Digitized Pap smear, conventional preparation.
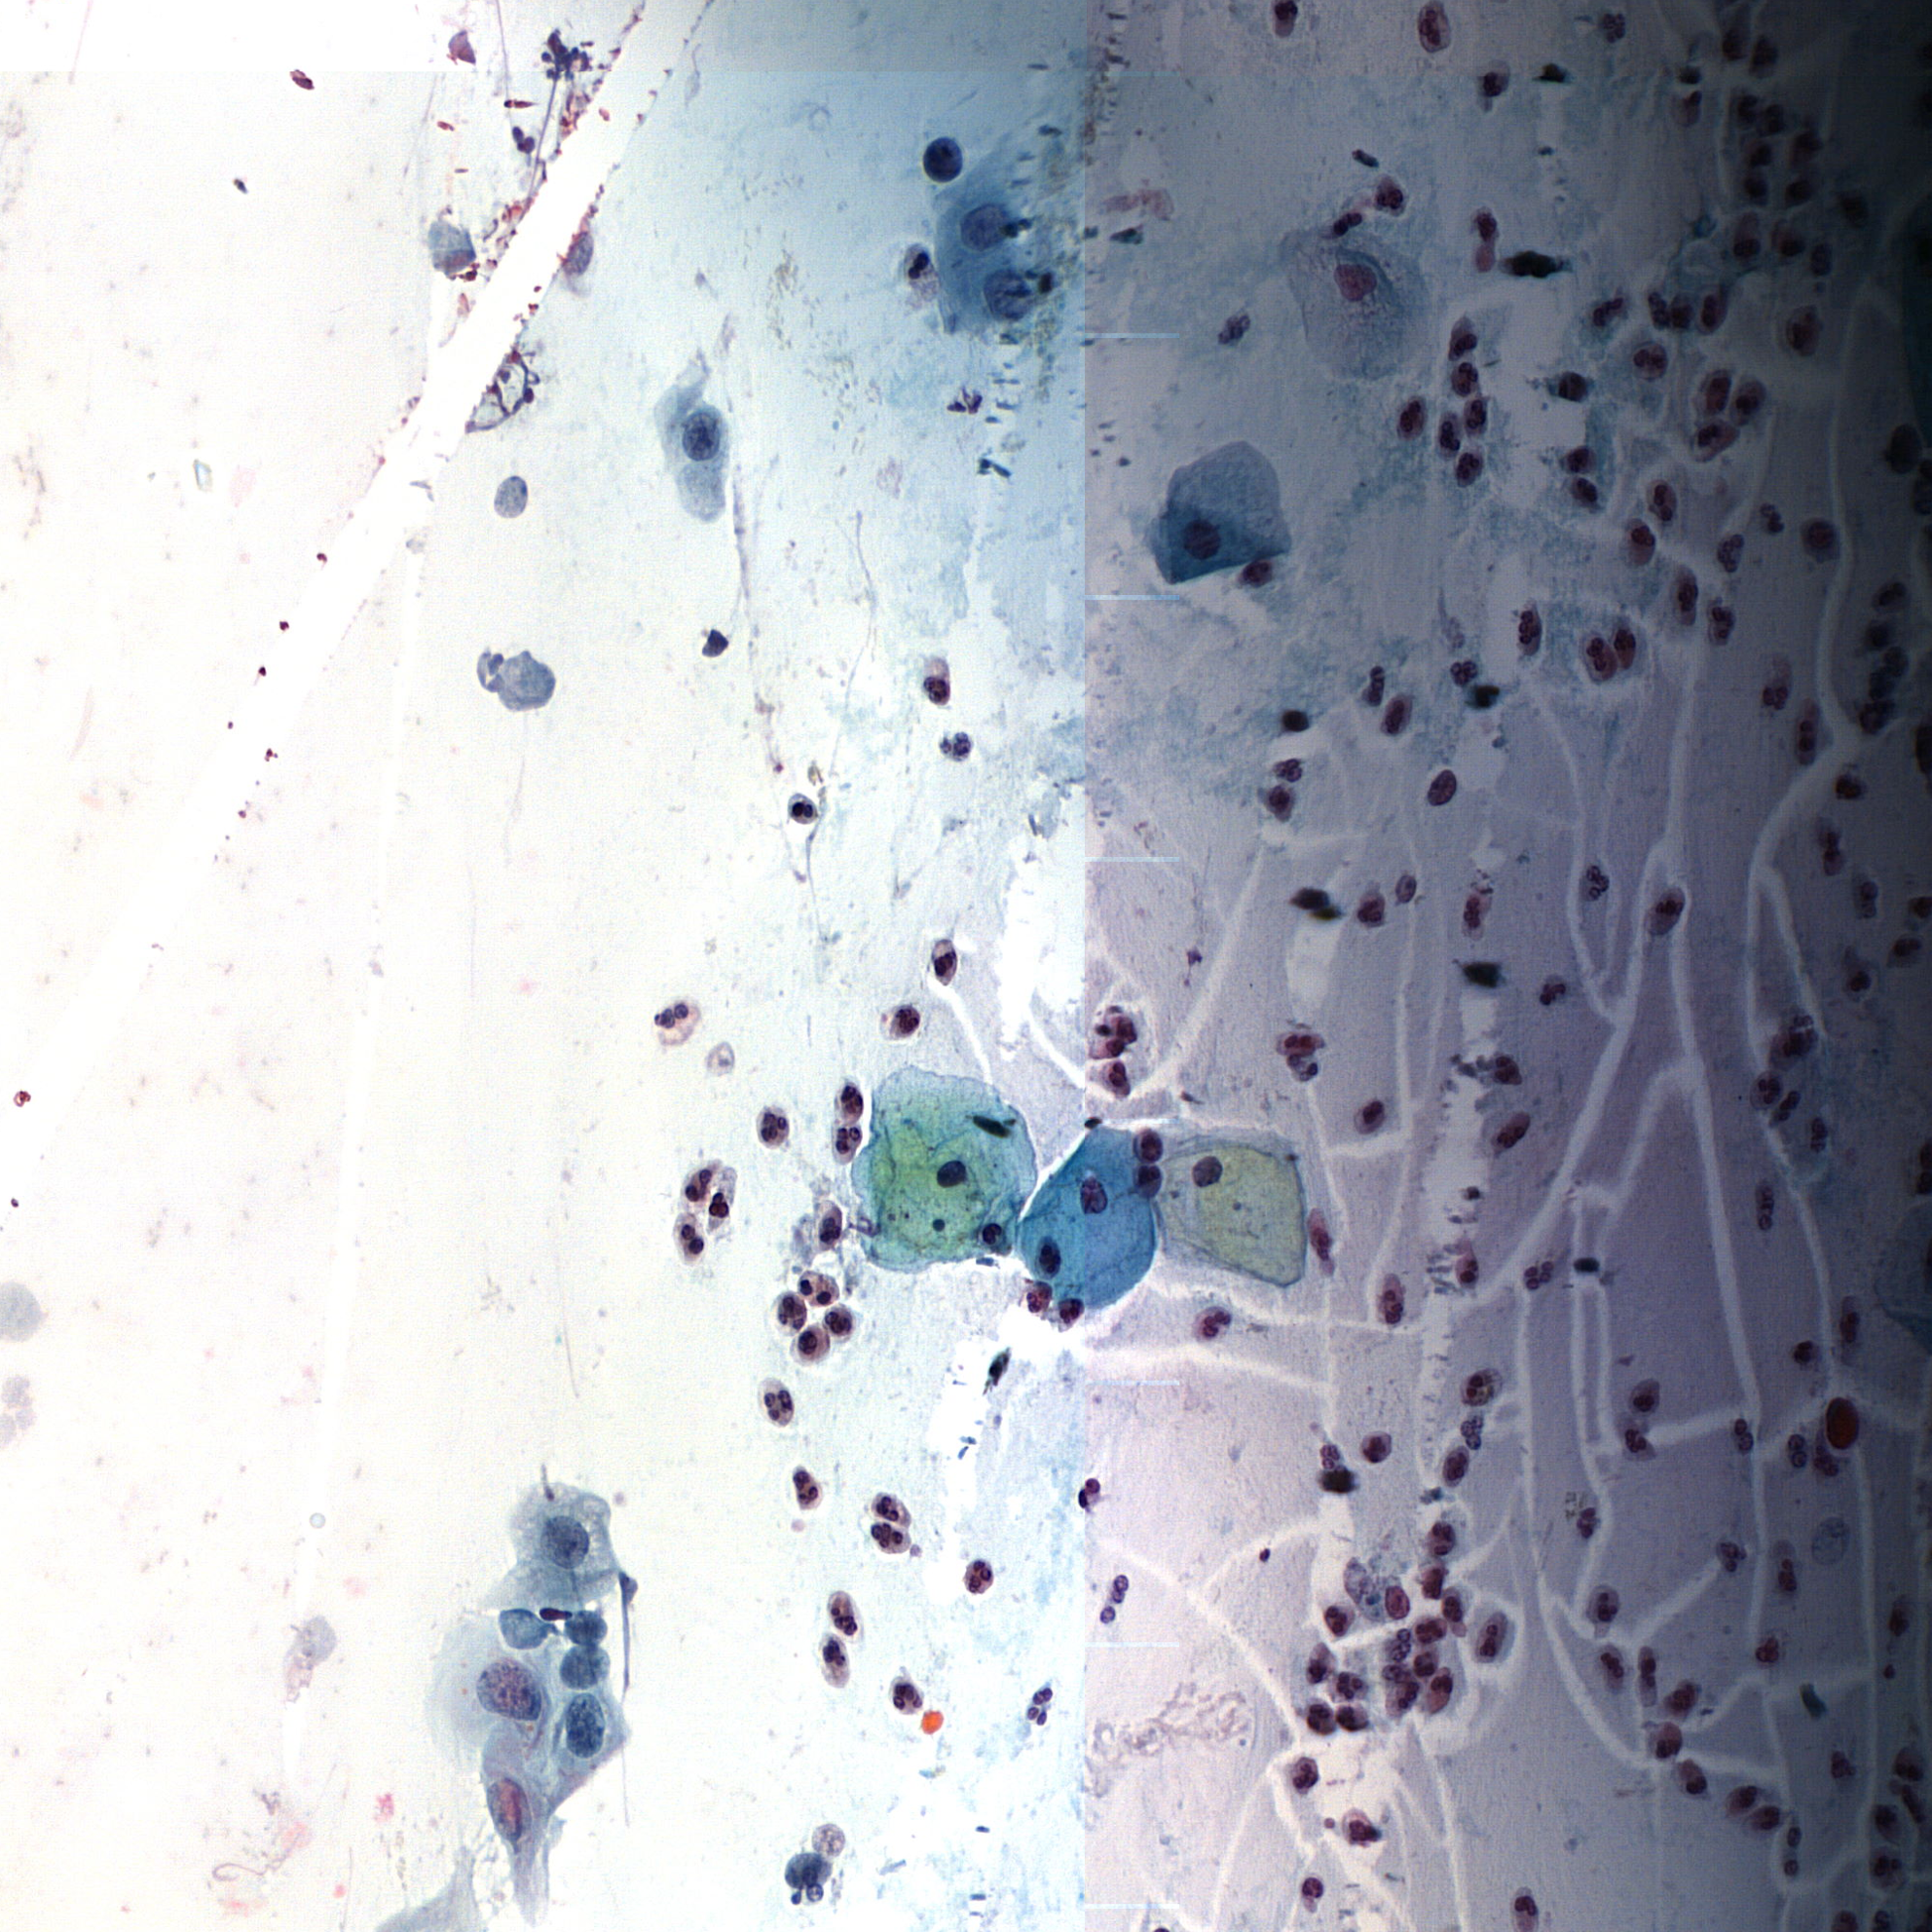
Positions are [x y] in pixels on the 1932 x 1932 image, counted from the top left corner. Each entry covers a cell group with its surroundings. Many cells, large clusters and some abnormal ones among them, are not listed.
Normal cells (NILM) at [996 261]
Normal cells (NILM) at [1382 275]
Normal cells (NILM) at [1212 511]
Normal cells (NILM) at [564 1552]
Abnormal epithelial cells at [542 1713]